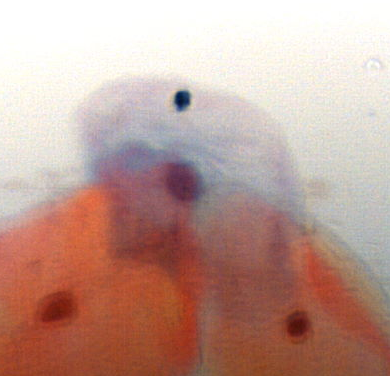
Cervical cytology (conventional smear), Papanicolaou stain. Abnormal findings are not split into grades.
Classified as normal cells (NILM).